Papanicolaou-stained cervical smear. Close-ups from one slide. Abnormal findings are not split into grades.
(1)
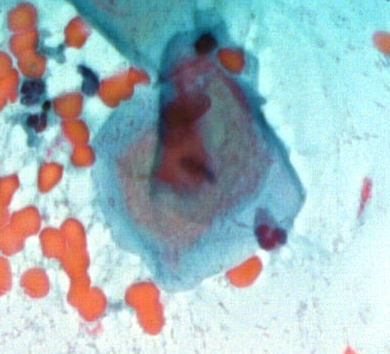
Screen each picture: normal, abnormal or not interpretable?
No epithelial abnormality (NILM).
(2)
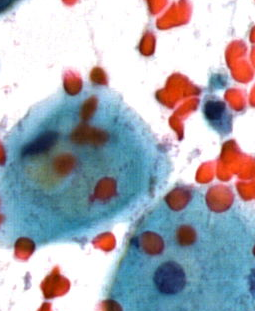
Classified as no epithelial abnormality (NILM).
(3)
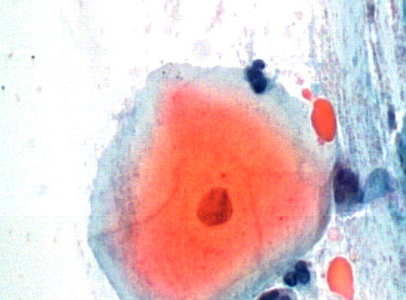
Read as no epithelial abnormality (NILM).
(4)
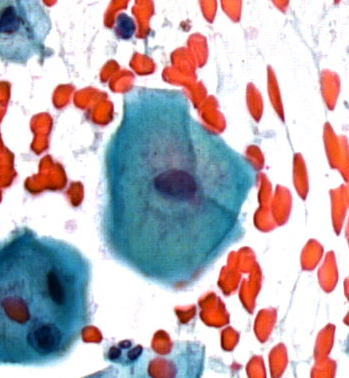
No epithelial abnormality (NILM).